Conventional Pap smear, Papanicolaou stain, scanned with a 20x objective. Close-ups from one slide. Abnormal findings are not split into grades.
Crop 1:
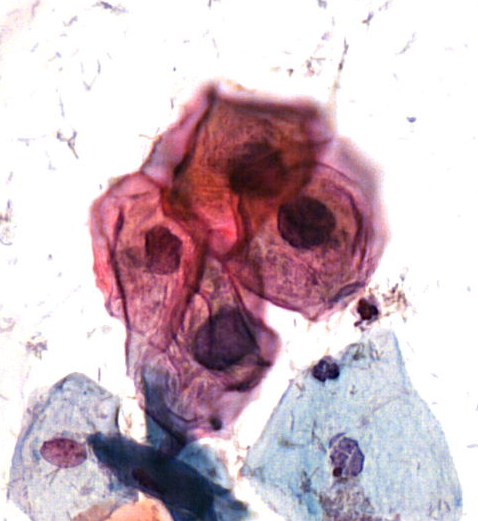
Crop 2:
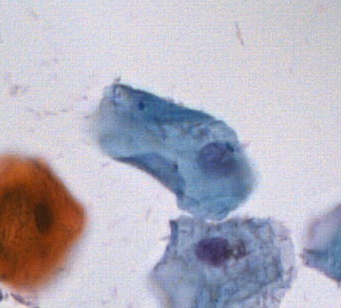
{"crop_1": "abnormal cells (epithelial cell abnormality)", "crop_2": "not interpretable"}